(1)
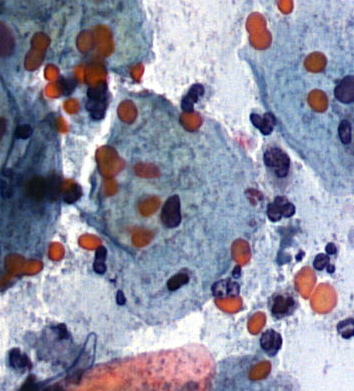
Digitized Pap smear, conventional preparation.
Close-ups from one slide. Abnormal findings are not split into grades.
Seen here: normal cells (NILM).
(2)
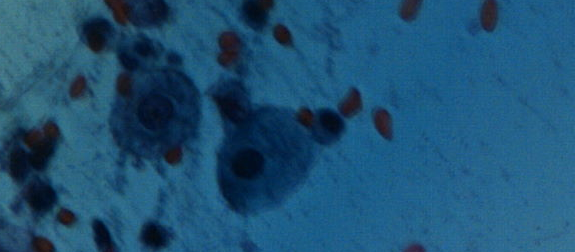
Read as not interpretable.
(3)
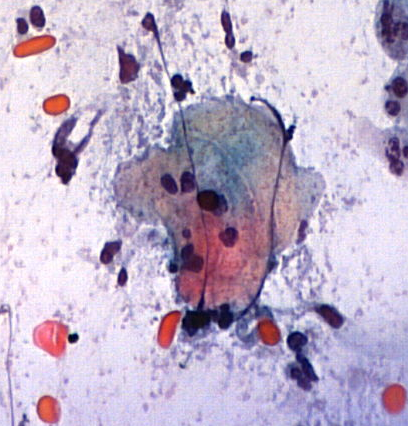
Normal cells (NILM).
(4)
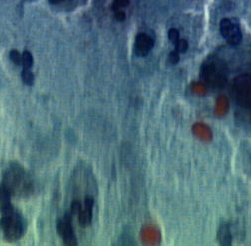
Not interpretable.